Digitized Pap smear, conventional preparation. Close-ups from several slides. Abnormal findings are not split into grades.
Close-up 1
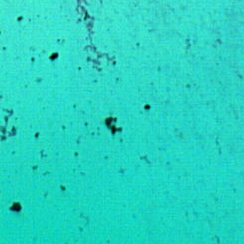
Read as not suitable for evaluation.
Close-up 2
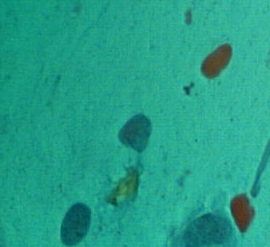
Read as not suitable for evaluation.
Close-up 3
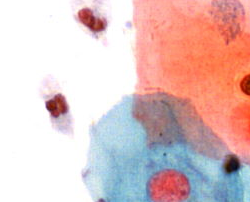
Interpretation: negative for intraepithelial lesion or malignancy (NILM).